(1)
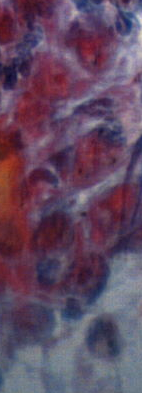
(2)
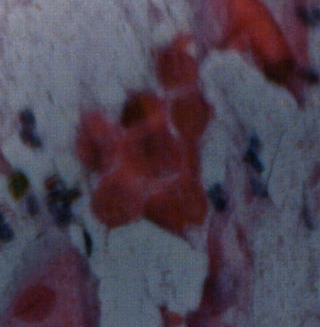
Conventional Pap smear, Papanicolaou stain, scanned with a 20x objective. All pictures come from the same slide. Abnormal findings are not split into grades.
Image 1: unsuitable for assessment
Image 2: unsuitable for assessment